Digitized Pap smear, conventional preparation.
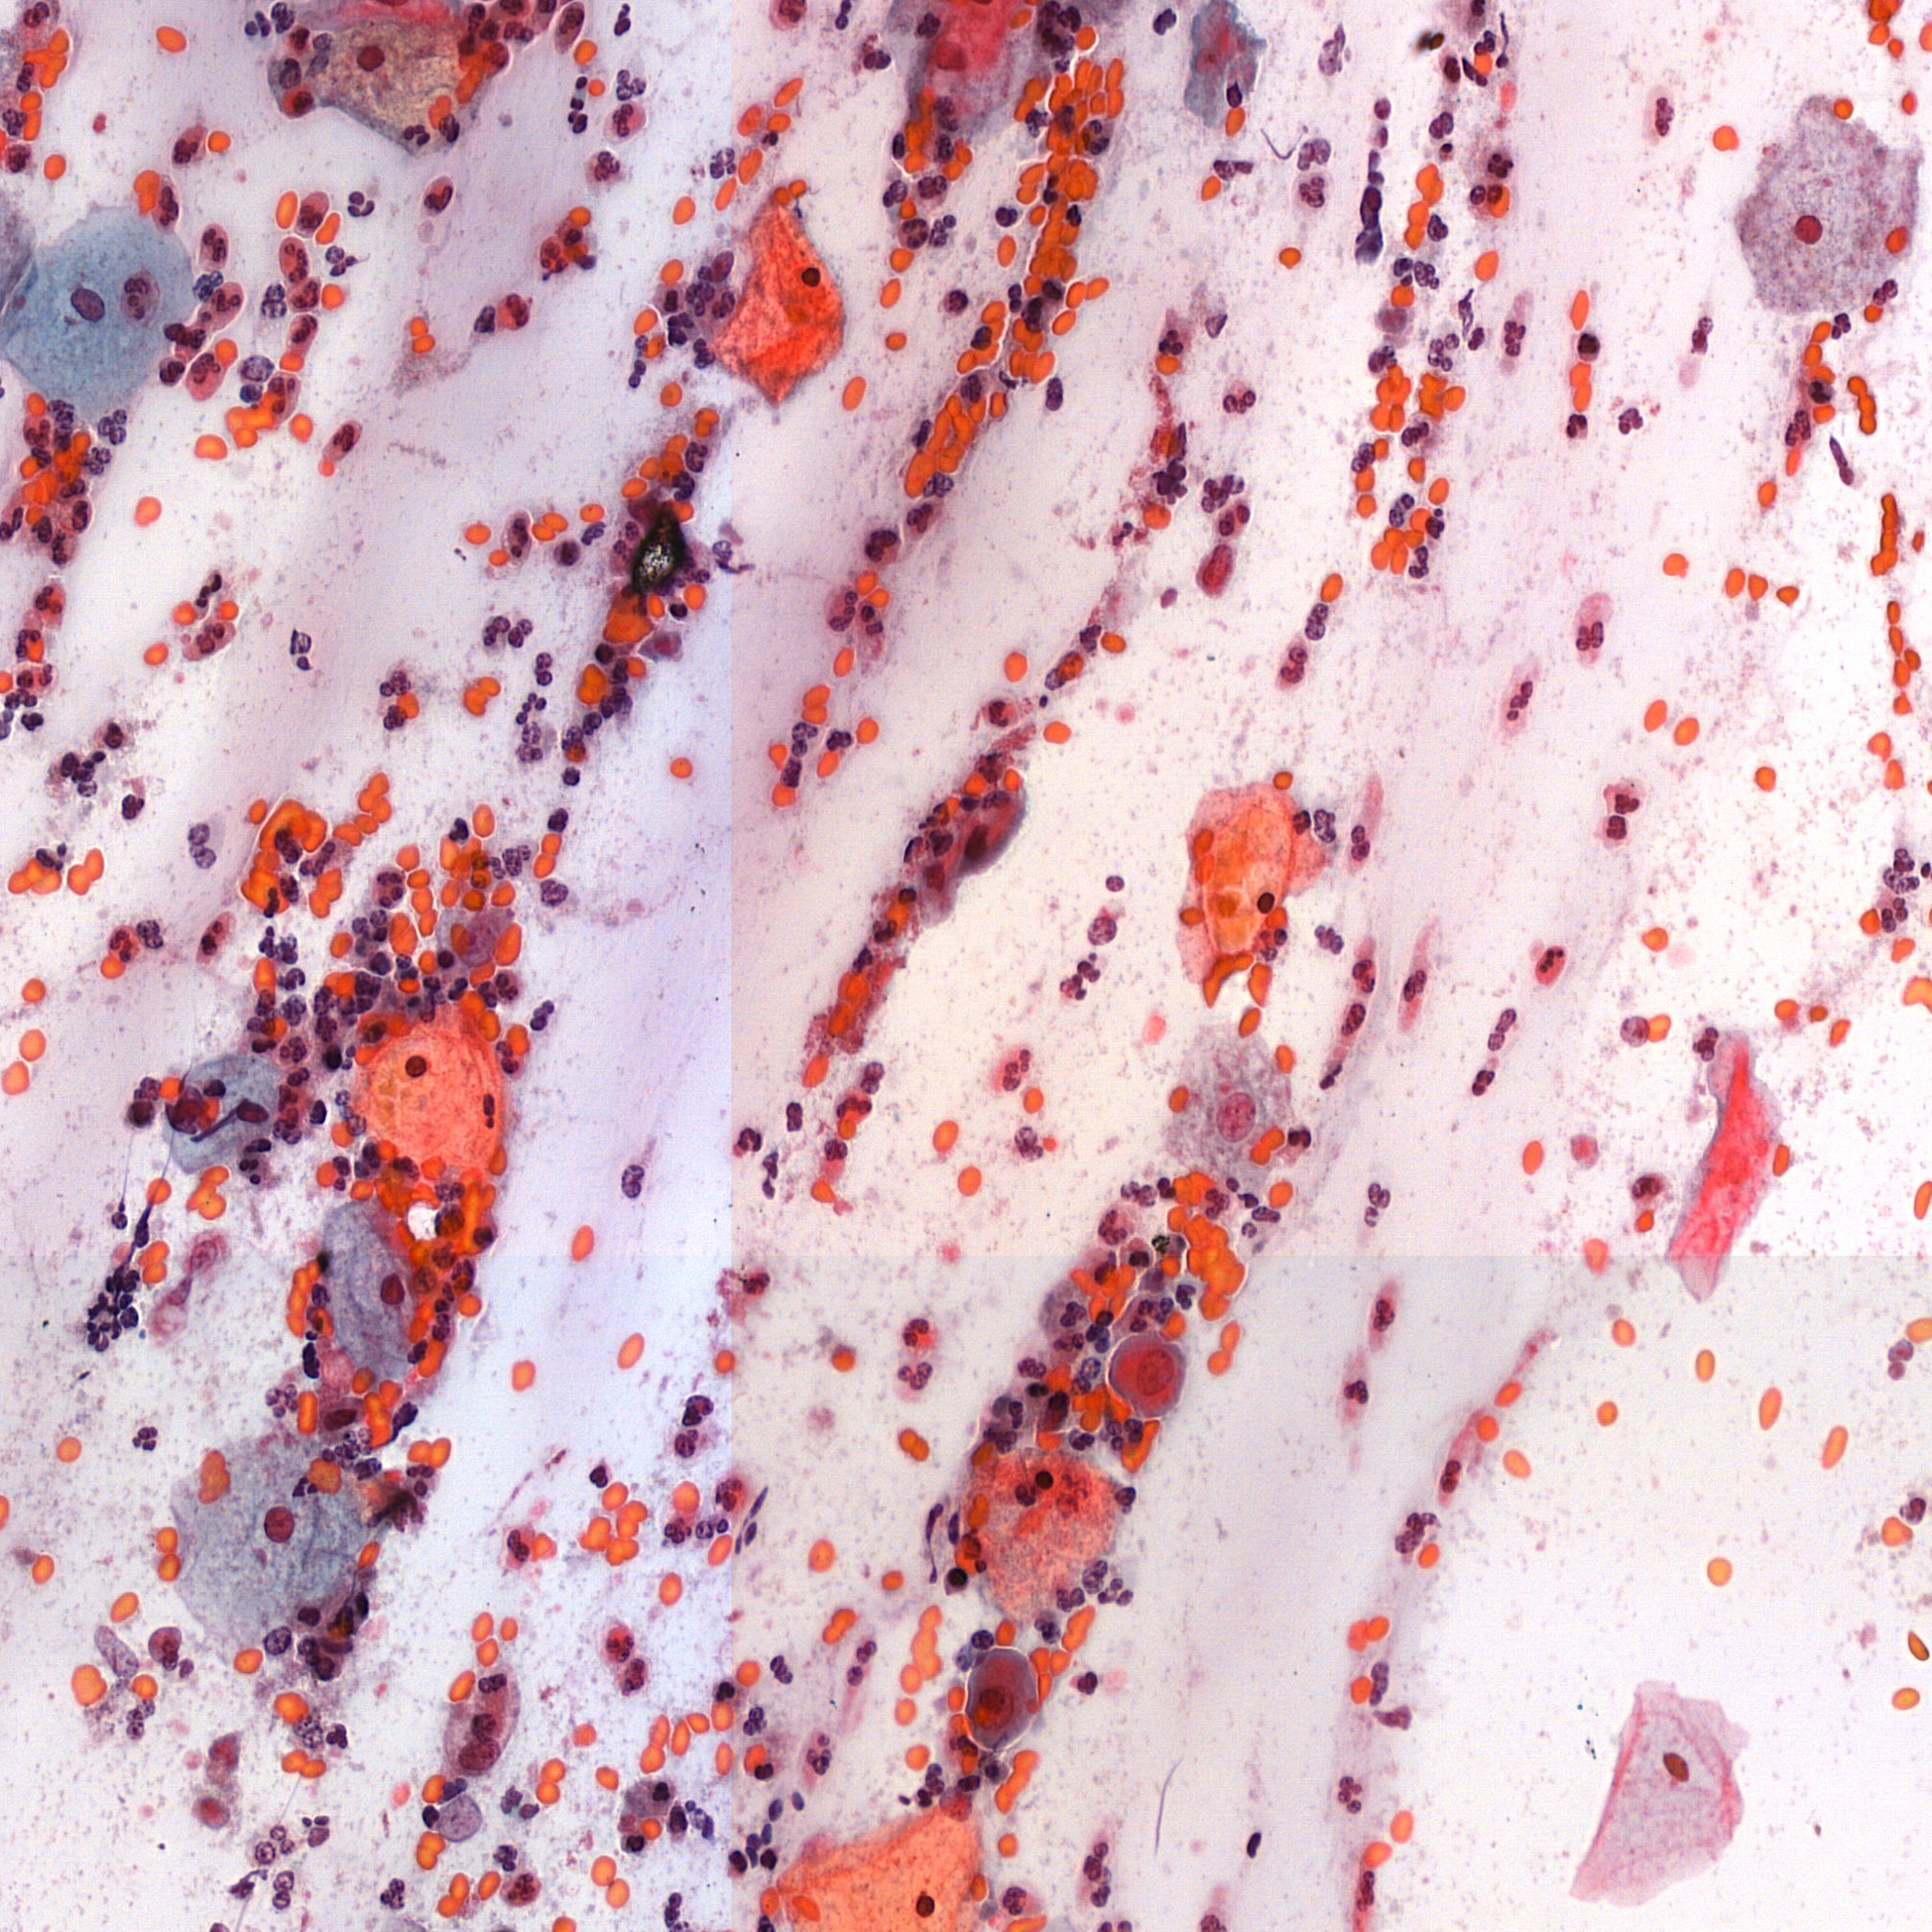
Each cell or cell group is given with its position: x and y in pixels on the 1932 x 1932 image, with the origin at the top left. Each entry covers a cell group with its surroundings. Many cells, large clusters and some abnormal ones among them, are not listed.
1. Not interpretable: x=1457, y=5
2. Normal cells (NILM): x=1808, y=225
3. Normal cells (NILM): x=783, y=279
4. Normal cells (NILM): x=438, y=1103
5. Normal cells (NILM): x=302, y=1518
6. Normal cells (NILM): x=1664, y=1759
7. Not interpretable: x=868, y=1881